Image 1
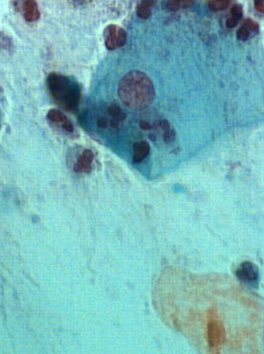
Conventional Pap smear, Papanicolaou stain, scanned with a 20x objective.
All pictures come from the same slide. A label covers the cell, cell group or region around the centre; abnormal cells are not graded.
No epithelial abnormality (NILM).
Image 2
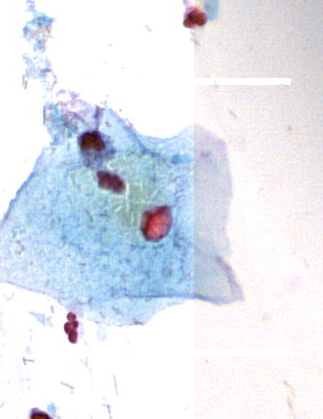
Interpretation: no epithelial abnormality (NILM).
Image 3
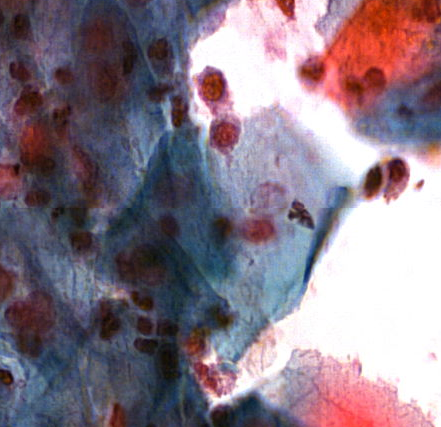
No epithelial abnormality (NILM).